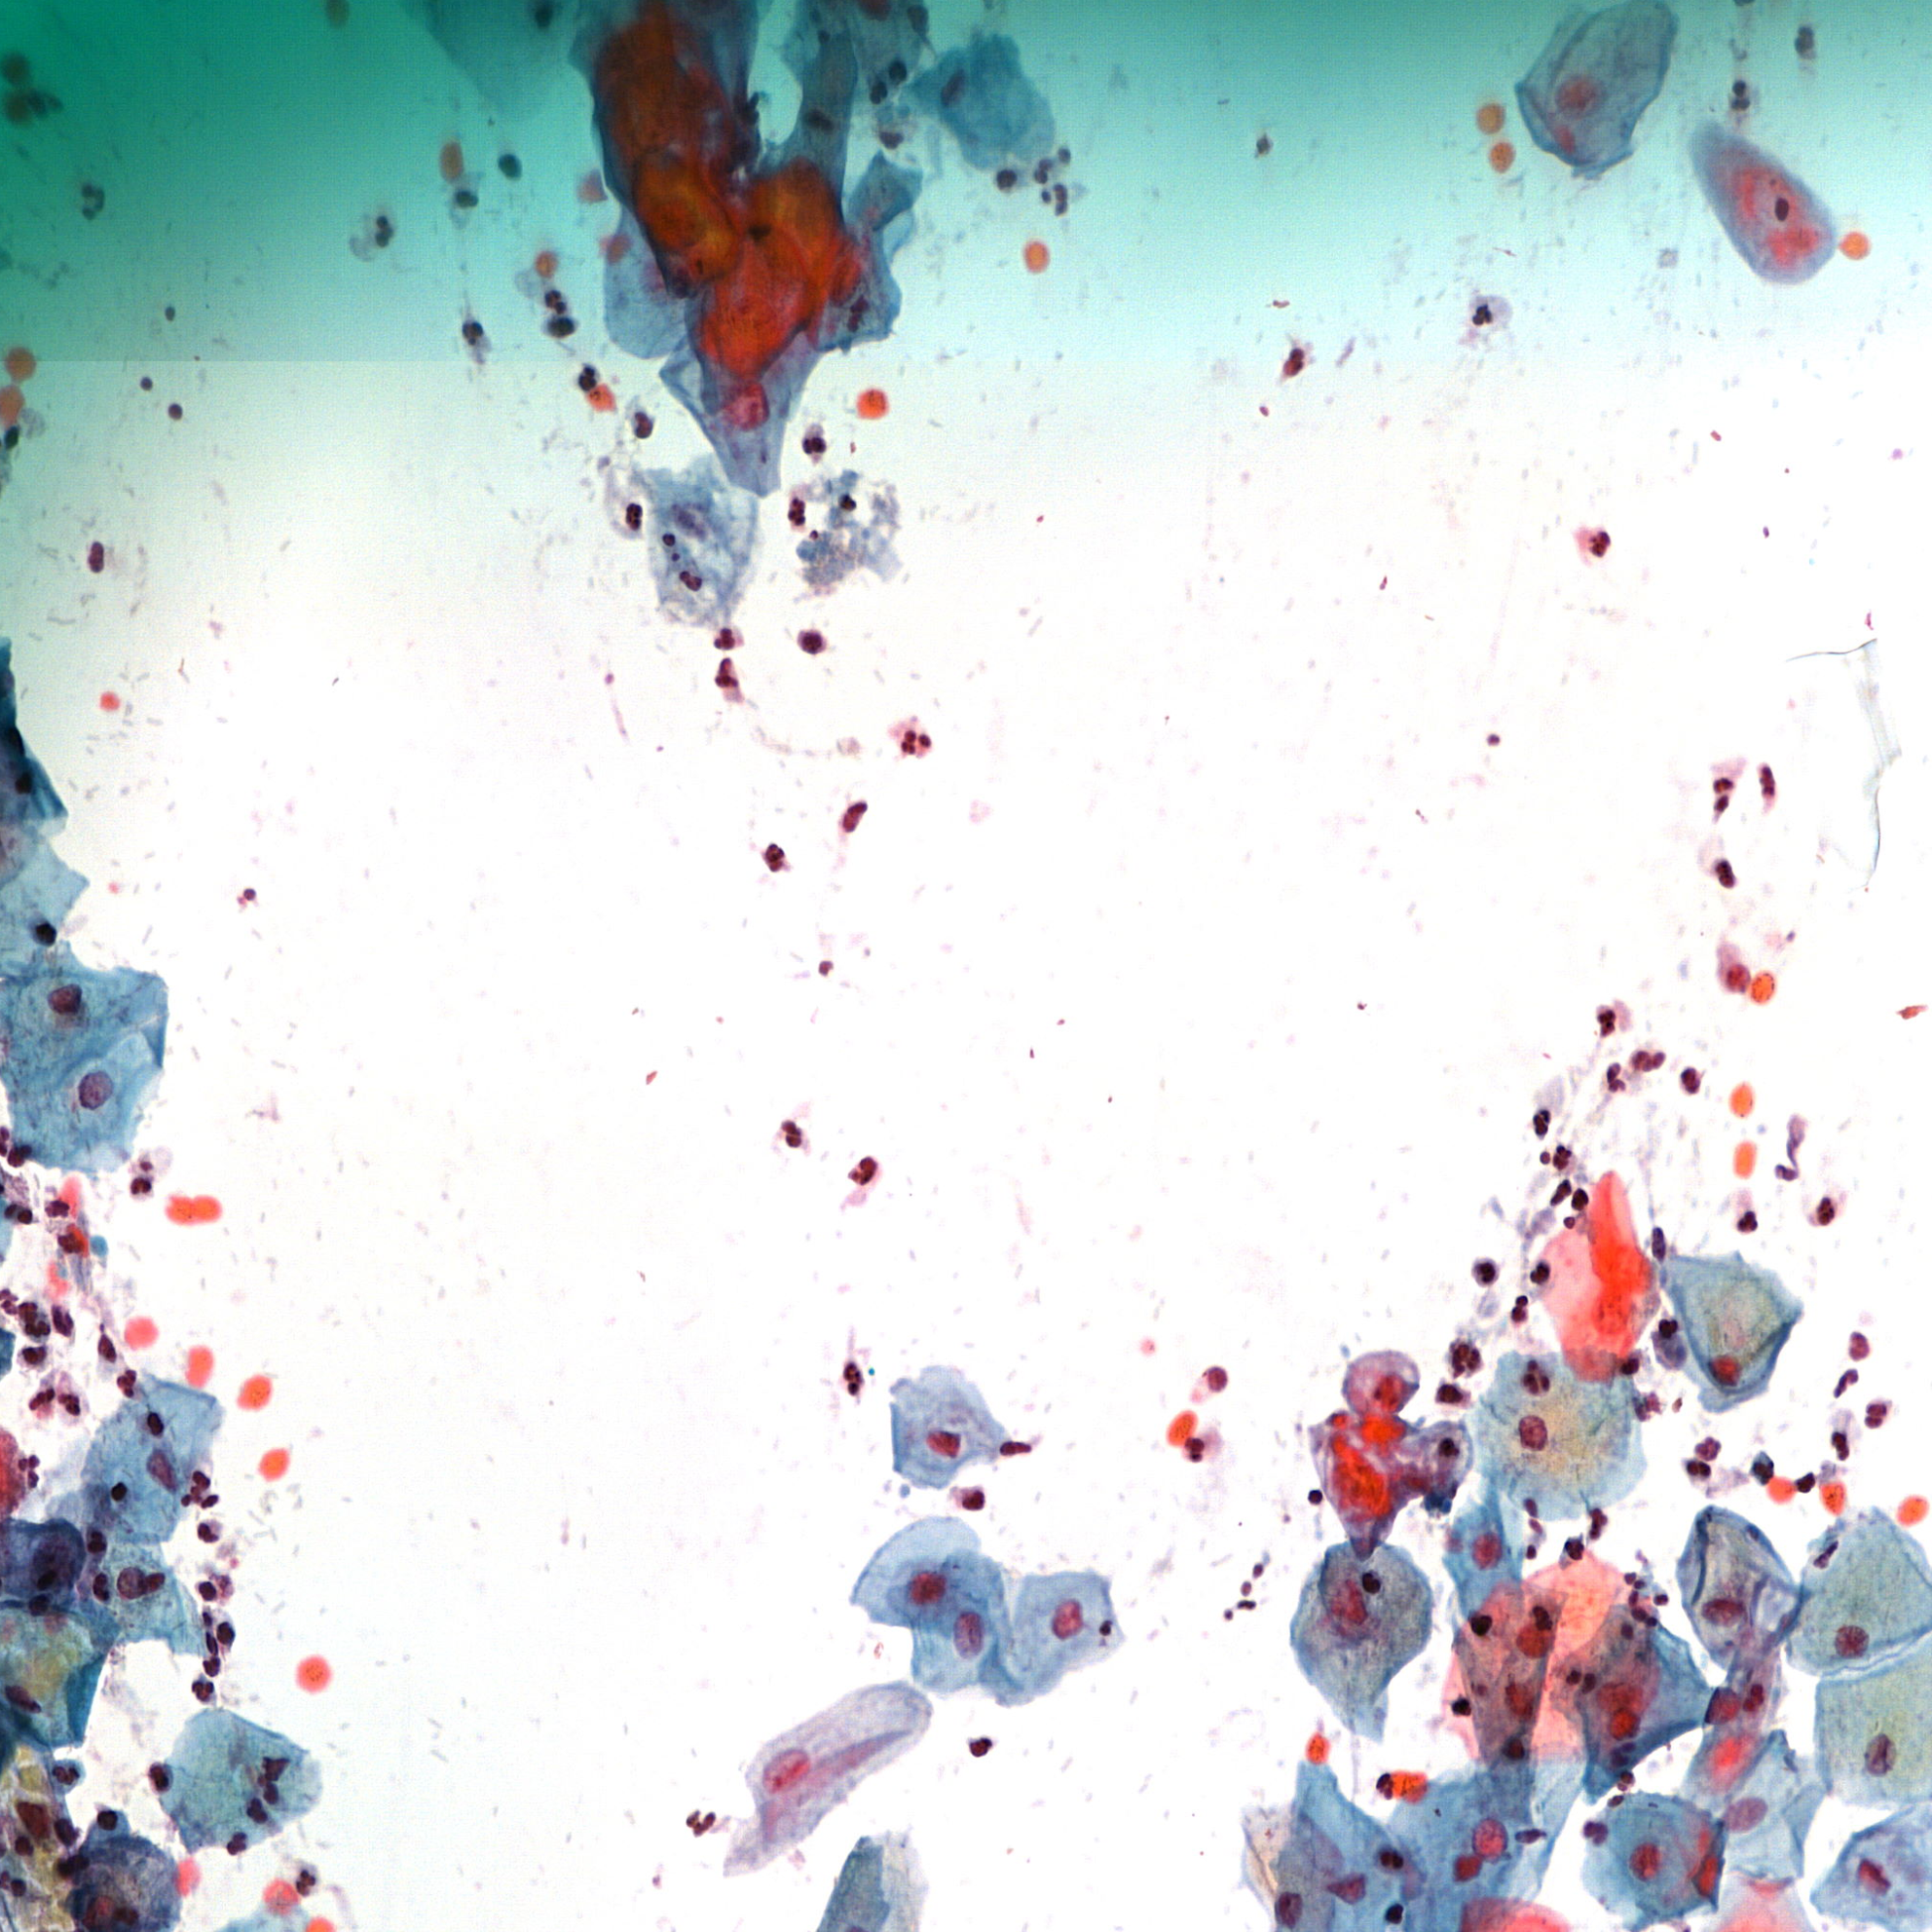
Cervical cytology (conventional smear), Papanicolaou stain.
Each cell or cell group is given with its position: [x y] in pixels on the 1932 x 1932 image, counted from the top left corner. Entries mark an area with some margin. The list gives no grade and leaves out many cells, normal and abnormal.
Abnormal epithelial cells: [762 411]
Normal, NILM: [1767 208]; [1724 1330]; [1562 1428]; [948 1429]; [989 1612]; [834 1765]
Unsuitable for assessment: [238 1783]